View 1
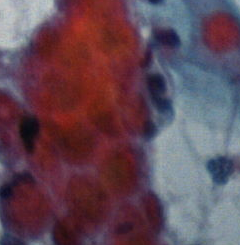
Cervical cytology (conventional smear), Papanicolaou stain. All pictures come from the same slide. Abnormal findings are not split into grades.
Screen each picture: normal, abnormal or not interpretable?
Read as abnormal epithelial cells.
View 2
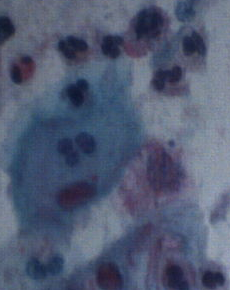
Classified as not interpretable.
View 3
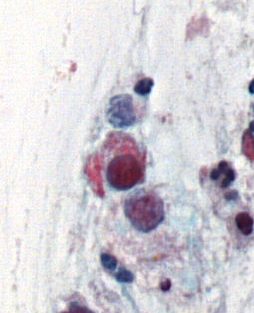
Seen here: not interpretable.
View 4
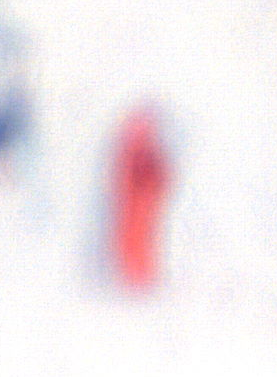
Classified as not interpretable.
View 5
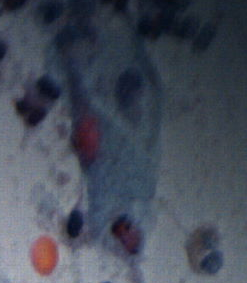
Not interpretable.